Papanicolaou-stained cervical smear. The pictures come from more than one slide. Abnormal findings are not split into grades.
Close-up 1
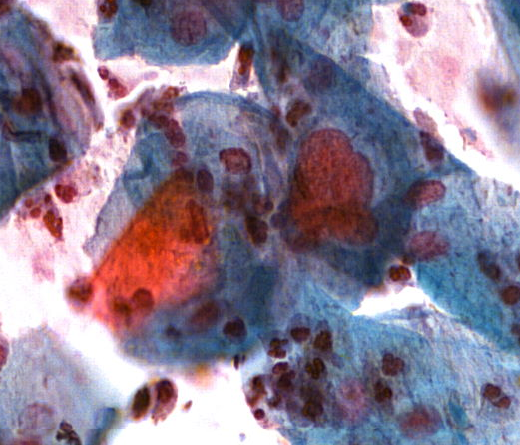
Seen here: epithelial cell abnormality.
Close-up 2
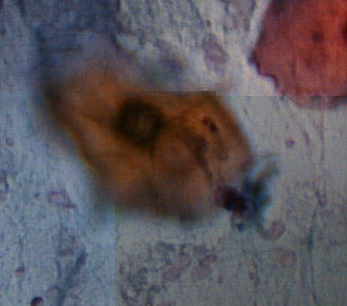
Interpretation: unsuitable for assessment.